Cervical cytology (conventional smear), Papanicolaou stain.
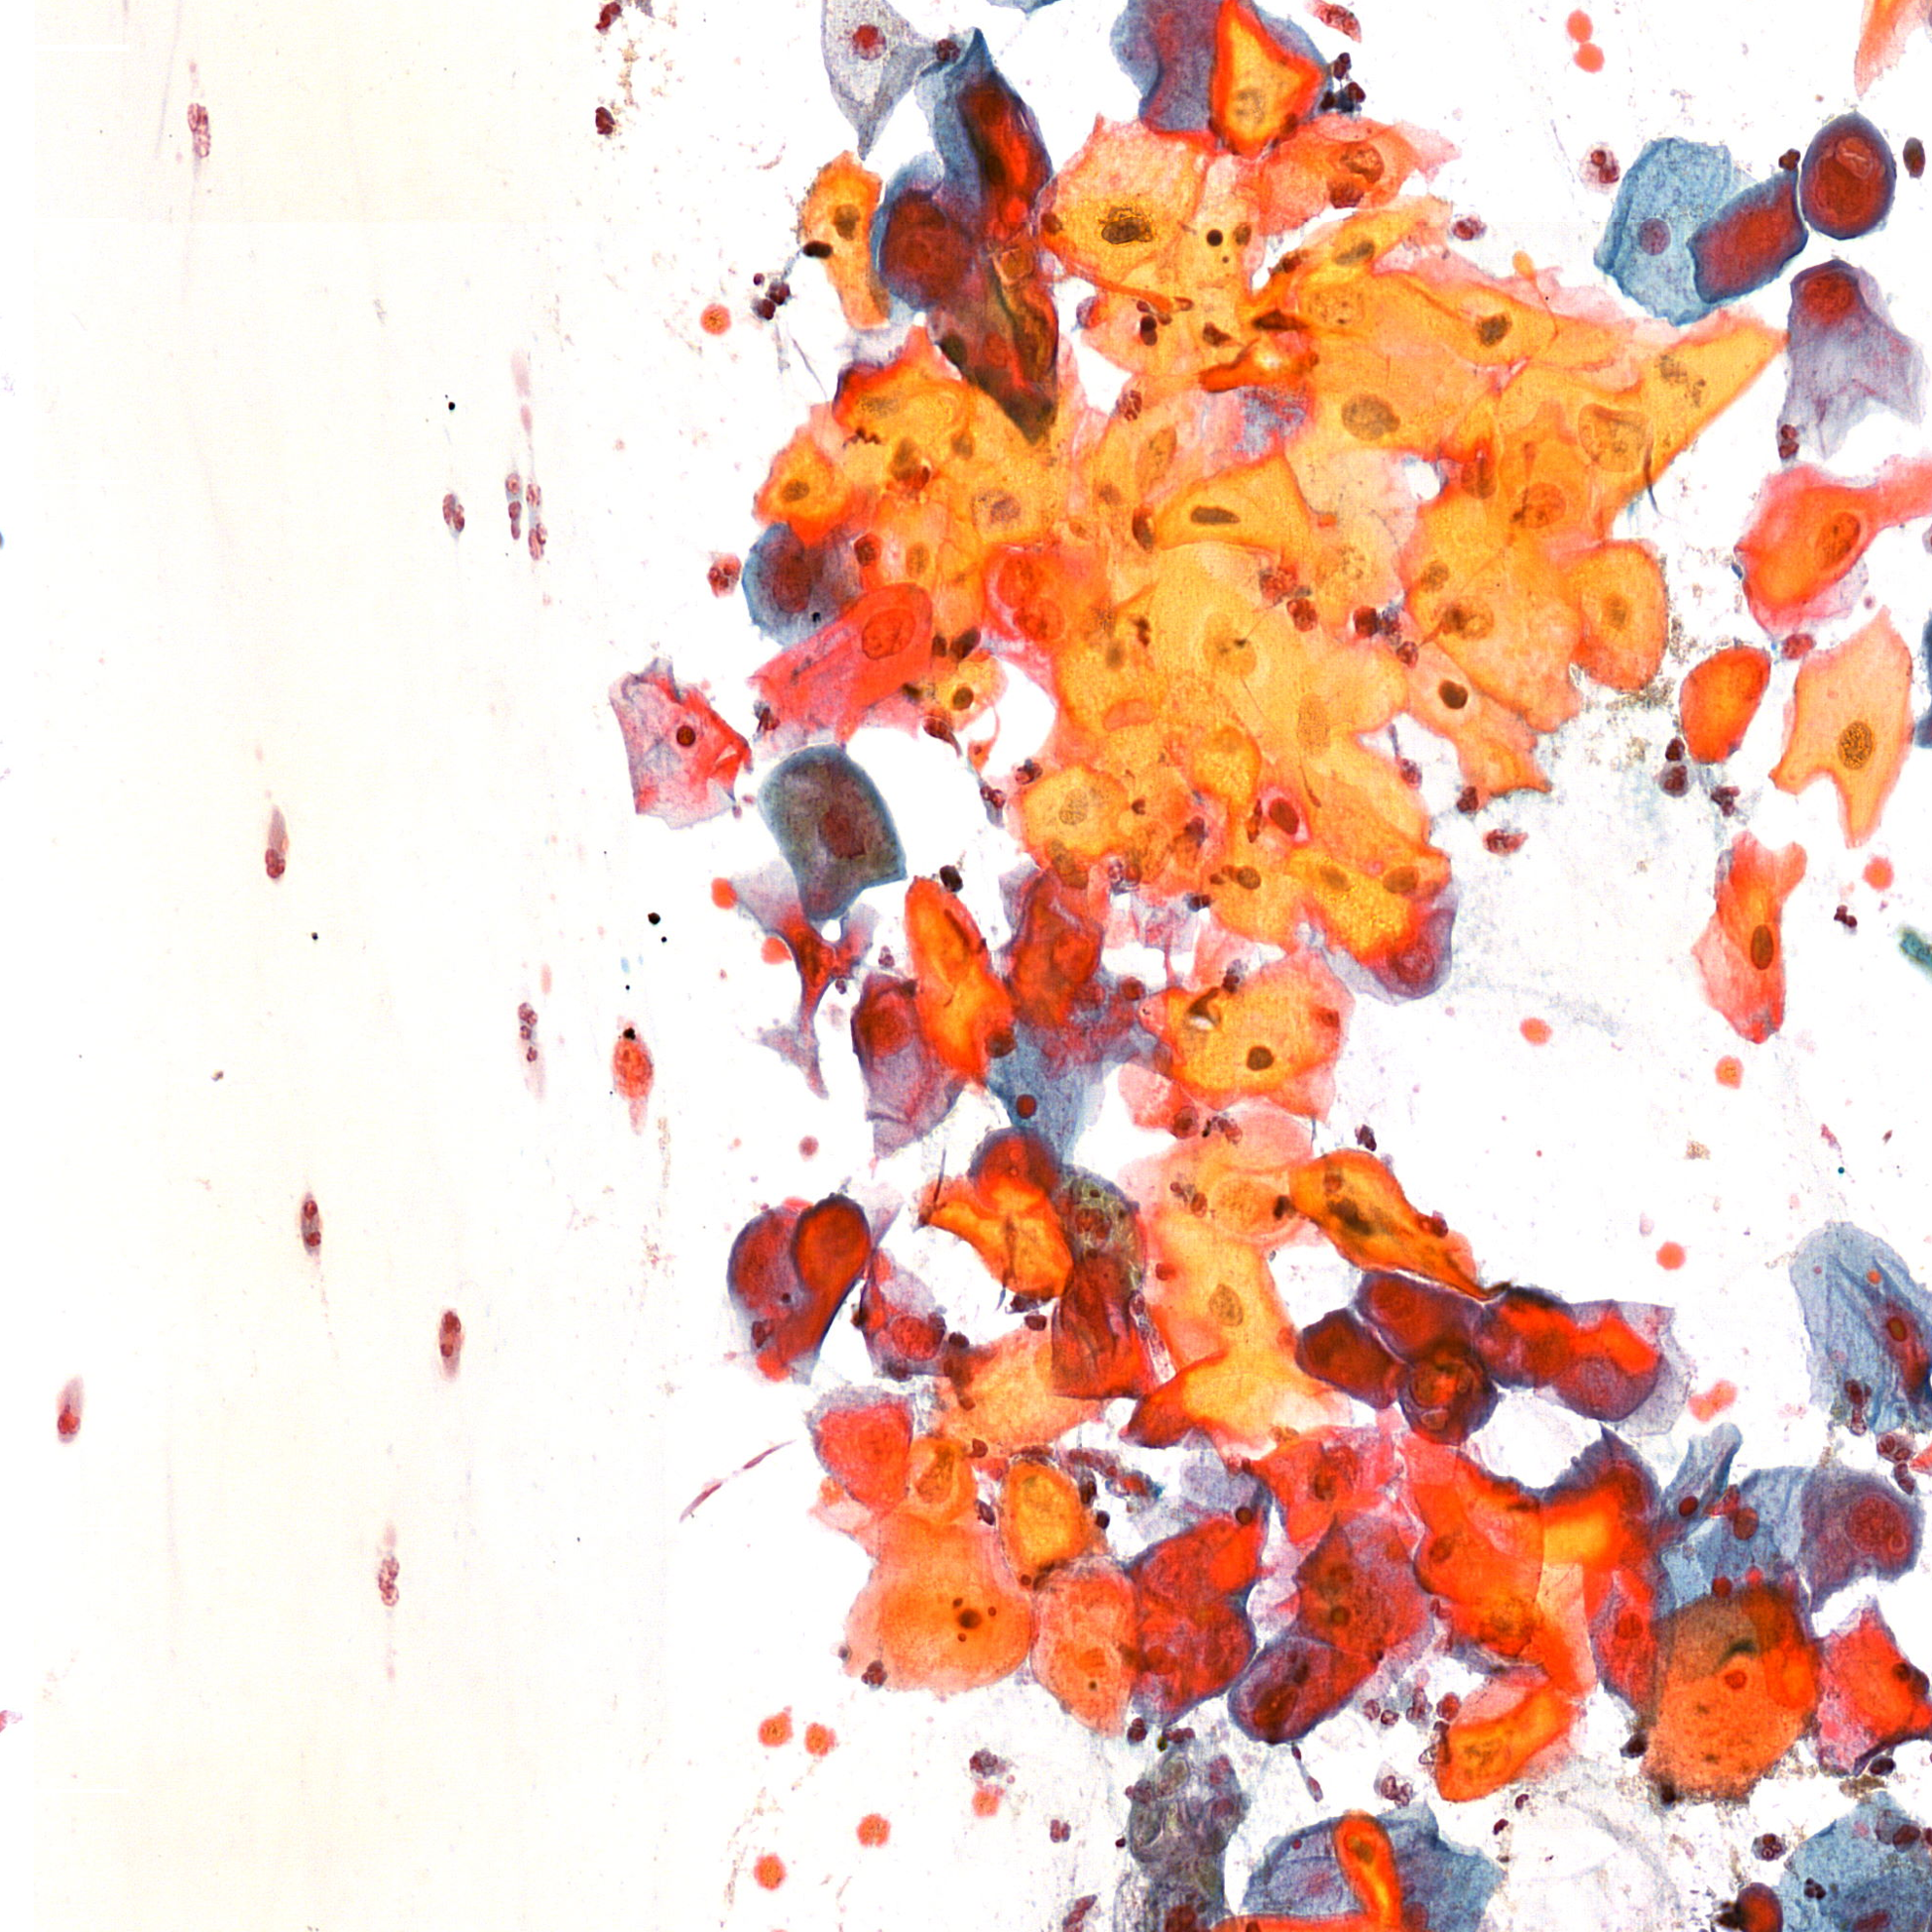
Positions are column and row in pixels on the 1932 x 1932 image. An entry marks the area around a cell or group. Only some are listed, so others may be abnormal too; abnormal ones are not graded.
Epithelial cell abnormality: column 834, row 822; column 1386, row 880; column 1086, row 1299
No epithelial abnormality (NILM): column 680, row 748